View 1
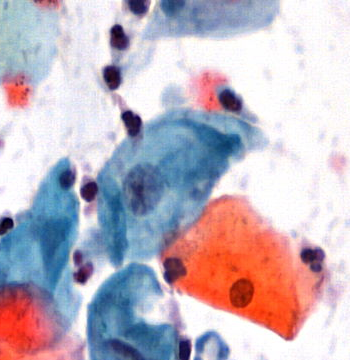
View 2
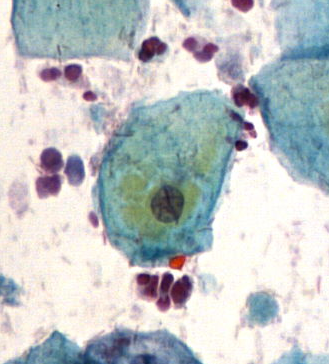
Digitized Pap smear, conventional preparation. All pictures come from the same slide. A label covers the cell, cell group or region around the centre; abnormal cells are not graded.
{"view_1": "normal cells (NILM)", "view_2": "normal cells (NILM)"}